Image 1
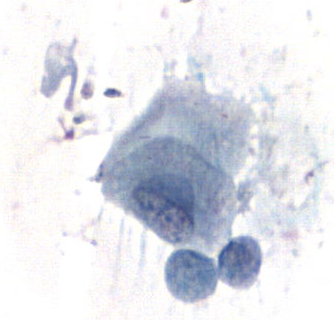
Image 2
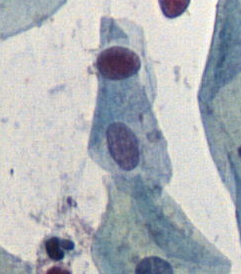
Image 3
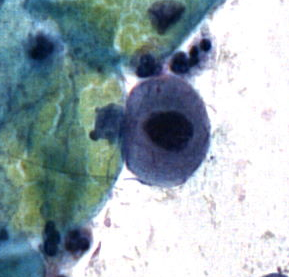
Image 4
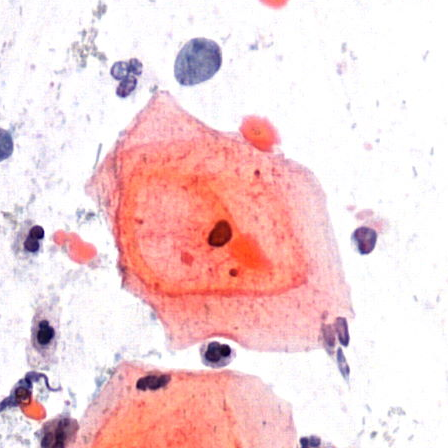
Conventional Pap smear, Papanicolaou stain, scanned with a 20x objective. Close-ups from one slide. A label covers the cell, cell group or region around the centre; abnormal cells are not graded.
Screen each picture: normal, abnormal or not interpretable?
Image 1: abnormal cells (epithelial cell abnormality)
Image 2: abnormal cells (epithelial cell abnormality)
Image 3: abnormal cells (epithelial cell abnormality)
Image 4: no epithelial abnormality (NILM)